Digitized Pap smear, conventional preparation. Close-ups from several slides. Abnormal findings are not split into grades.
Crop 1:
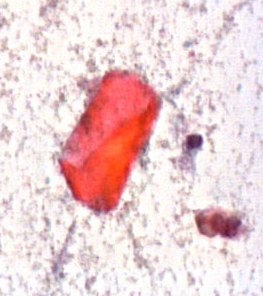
{"screening_result": "not interpretable"}
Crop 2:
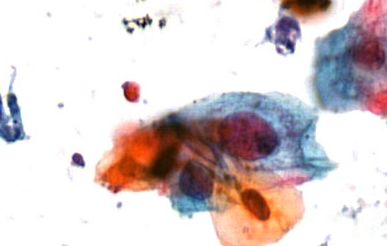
{"screening_result": "abnormal cells (epithelial cell abnormality)"}
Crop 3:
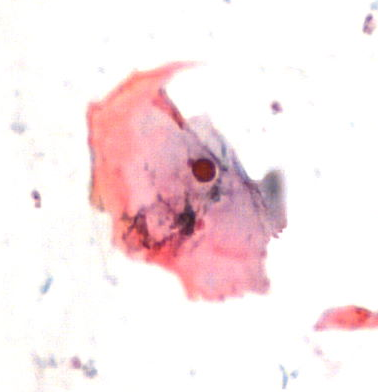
{"screening_result": "normal cells (NILM)"}
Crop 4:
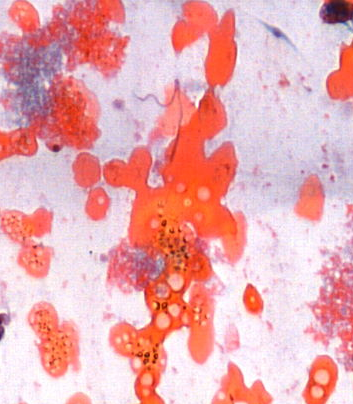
{"screening_result": "not interpretable"}
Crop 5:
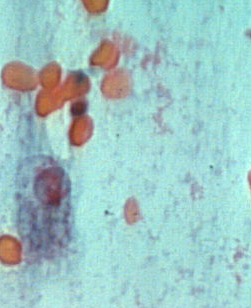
{"screening_result": "normal cells (NILM)"}
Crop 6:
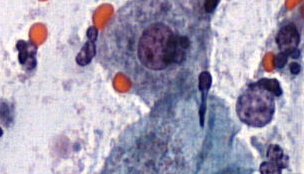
{"screening_result": "abnormal cells (epithelial cell abnormality)"}
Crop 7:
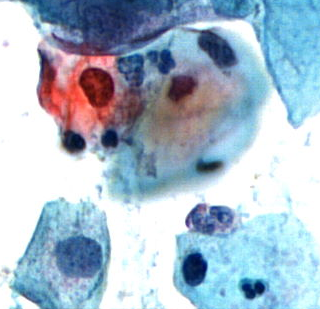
{"screening_result": "abnormal cells (epithelial cell abnormality)"}
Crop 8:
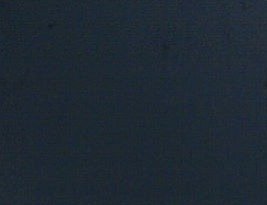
{"screening_result": "not interpretable"}